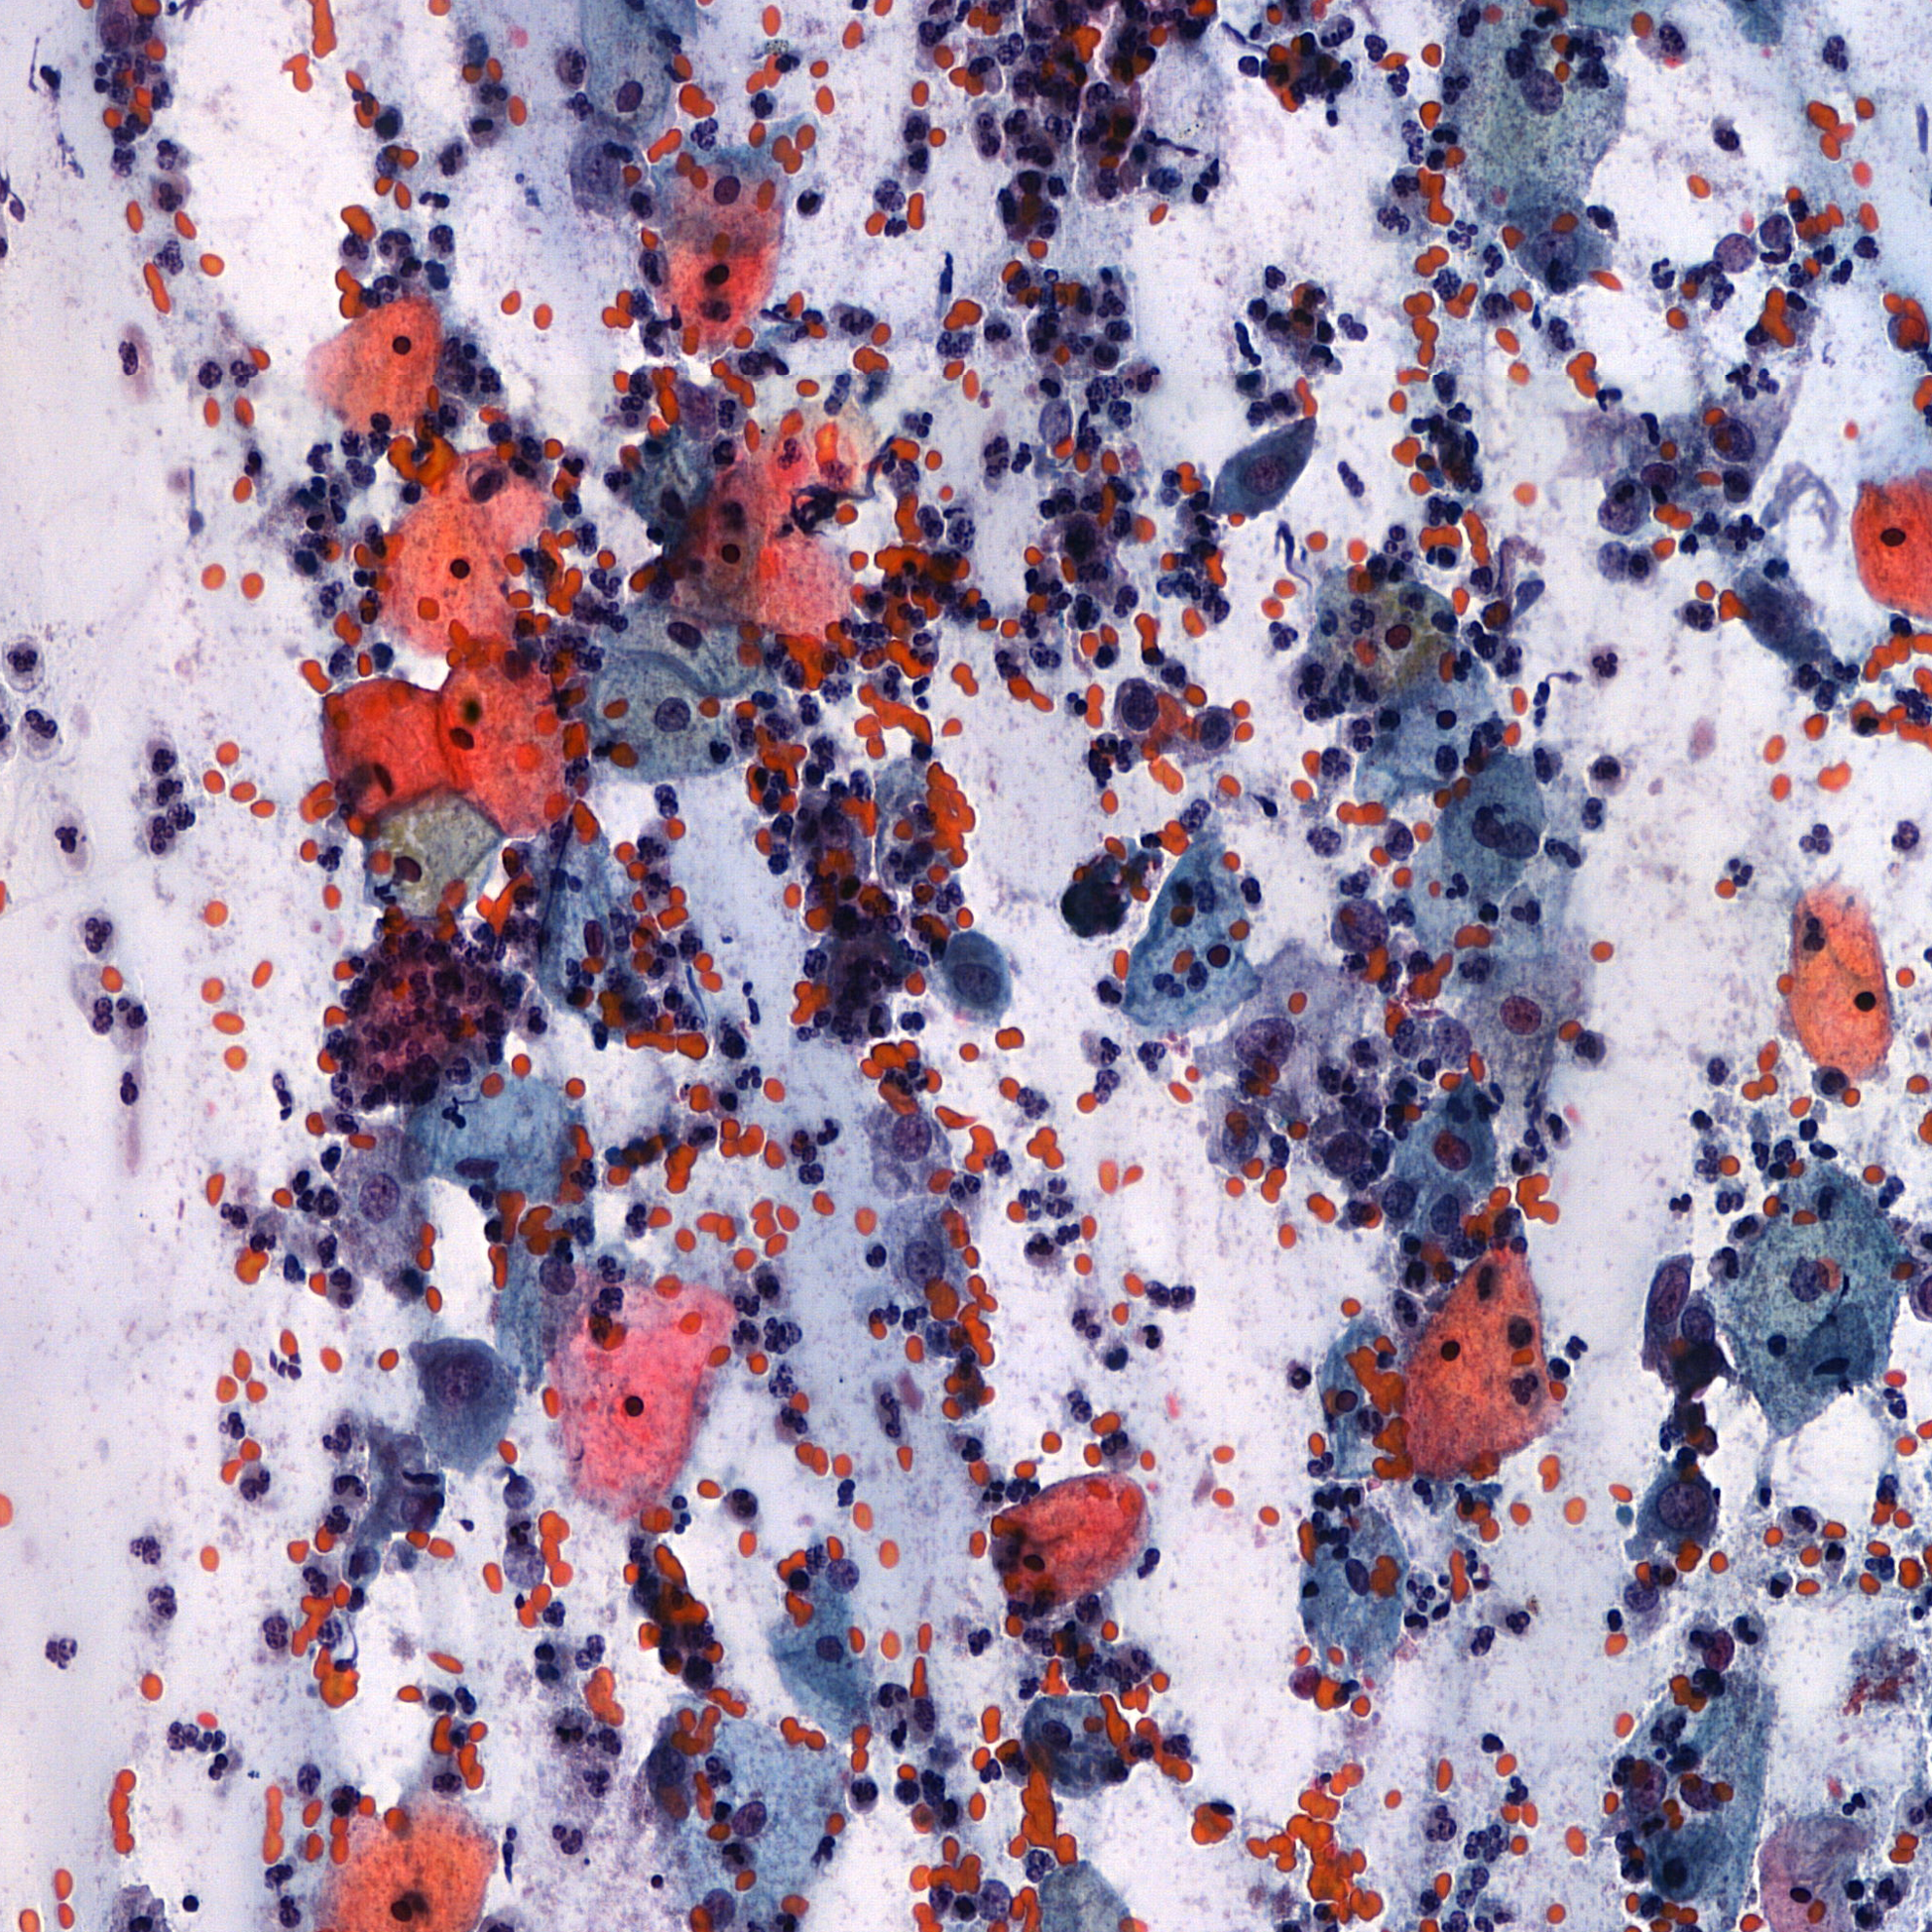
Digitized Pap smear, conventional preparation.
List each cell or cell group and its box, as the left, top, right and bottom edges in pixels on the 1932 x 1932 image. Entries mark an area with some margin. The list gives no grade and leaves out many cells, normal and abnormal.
Not suitable for evaluation at left=859, top=720, right=1073, bottom=938
Negative for intraepithelial lesion or malignancy (NILM) at left=1687, top=791, right=1932, bottom=1184
Negative for intraepithelial lesion or malignancy (NILM) at left=684, top=1524, right=983, bottom=1824